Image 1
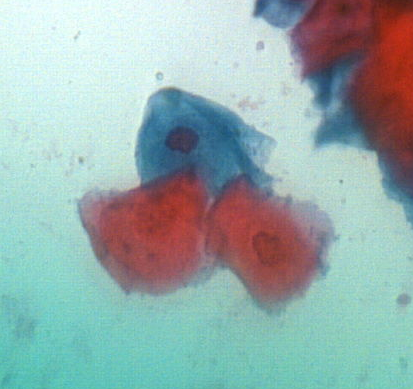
Papanicolaou-stained cervical smear.
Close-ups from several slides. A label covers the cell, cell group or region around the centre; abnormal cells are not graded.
{"screening_result": "normal cells (NILM)"}
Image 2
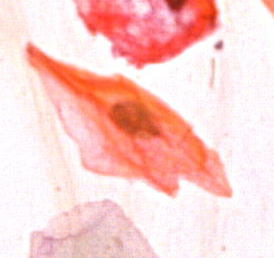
{"screening_result": "normal cells (NILM)"}